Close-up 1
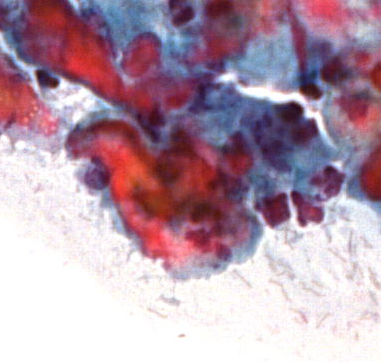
Papanicolaou-stained cervical smear.
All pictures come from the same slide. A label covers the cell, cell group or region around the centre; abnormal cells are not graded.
Screening result: unsuitable for assessment
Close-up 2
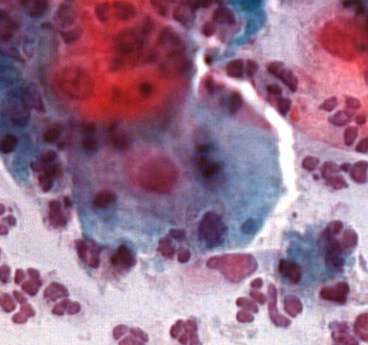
Screening result: negative for intraepithelial lesion or malignancy (NILM)
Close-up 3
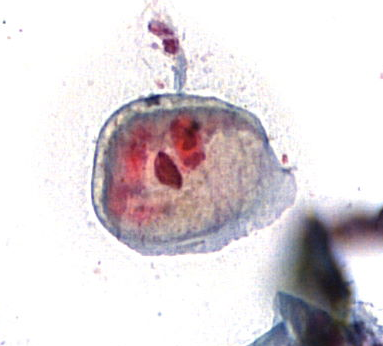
Screening result: negative for intraepithelial lesion or malignancy (NILM)
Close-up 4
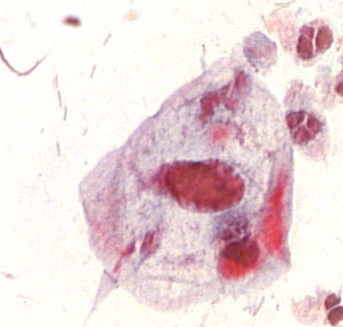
Screening result: abnormal cells (epithelial cell abnormality)
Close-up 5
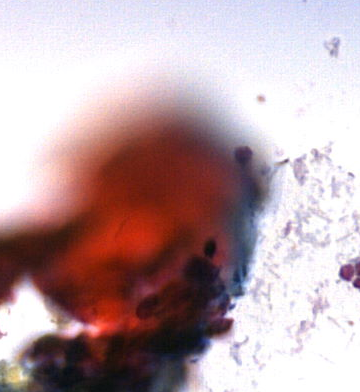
Screening result: unsuitable for assessment